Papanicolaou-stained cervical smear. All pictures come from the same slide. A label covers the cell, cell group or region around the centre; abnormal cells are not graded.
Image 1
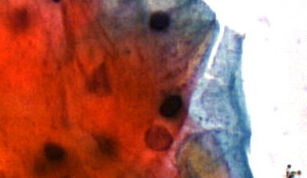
Read as not suitable for evaluation.
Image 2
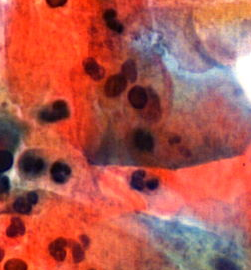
Read as normal, NILM.
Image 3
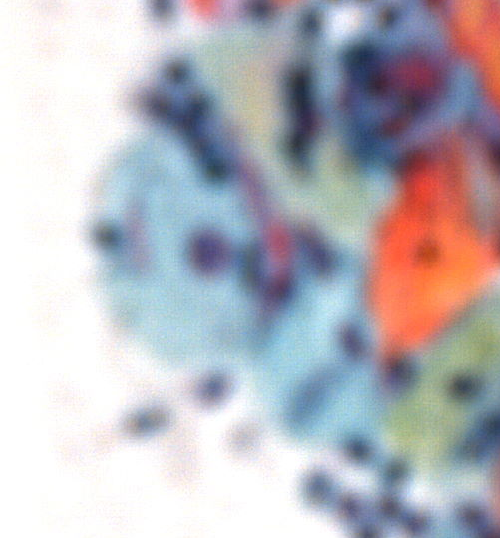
Interpretation: not suitable for evaluation.
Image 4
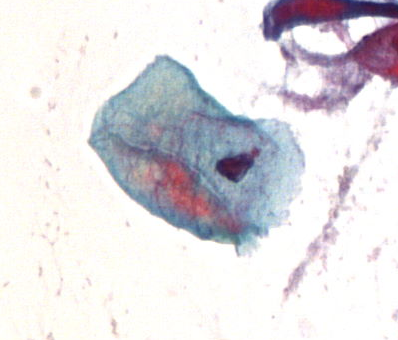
Classified as normal, NILM.
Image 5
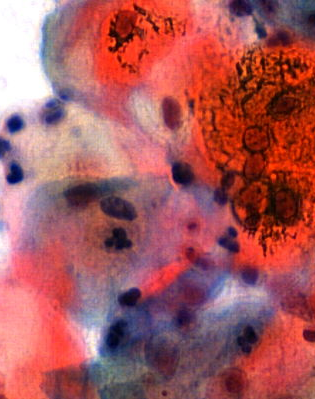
Interpretation: not suitable for evaluation.